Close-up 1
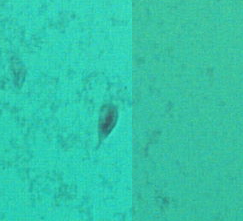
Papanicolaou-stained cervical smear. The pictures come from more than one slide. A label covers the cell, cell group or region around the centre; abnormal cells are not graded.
Screening result: unsuitable for assessment
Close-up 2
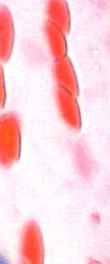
Screening result: unsuitable for assessment
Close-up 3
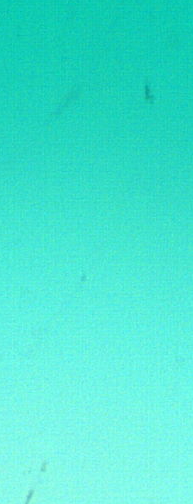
Screening result: unsuitable for assessment
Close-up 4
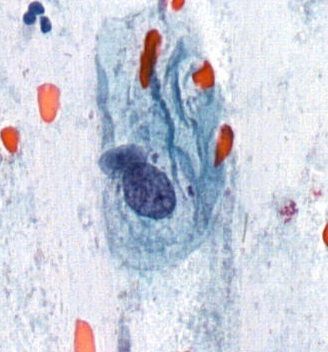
Screening result: no epithelial abnormality (NILM)
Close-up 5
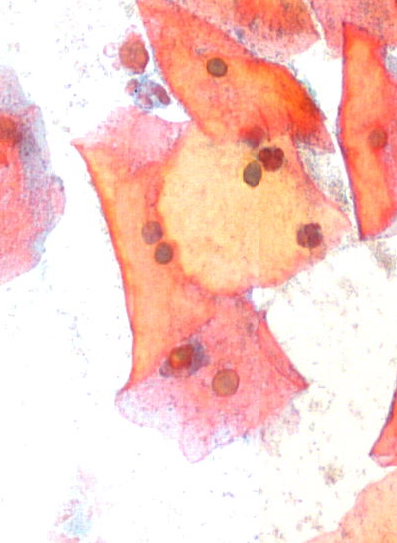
Screening result: no epithelial abnormality (NILM)
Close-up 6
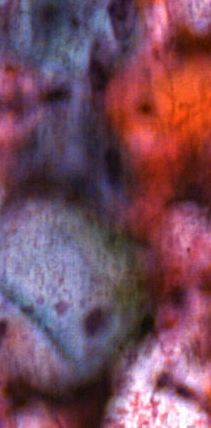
Screening result: unsuitable for assessment